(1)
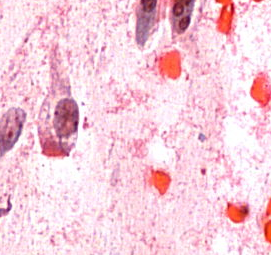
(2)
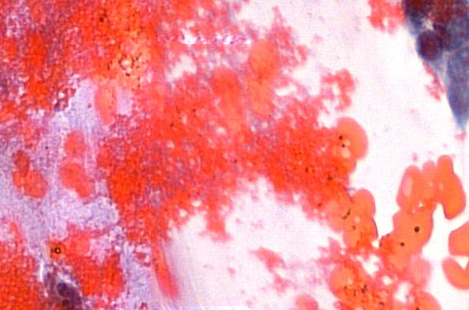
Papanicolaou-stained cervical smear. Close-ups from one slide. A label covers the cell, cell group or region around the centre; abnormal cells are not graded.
Image 1: not suitable for evaluation
Image 2: not suitable for evaluation